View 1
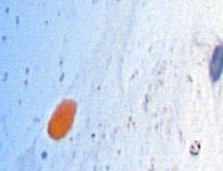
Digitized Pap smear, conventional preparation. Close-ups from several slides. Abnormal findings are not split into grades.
Screening result: unsuitable for assessment
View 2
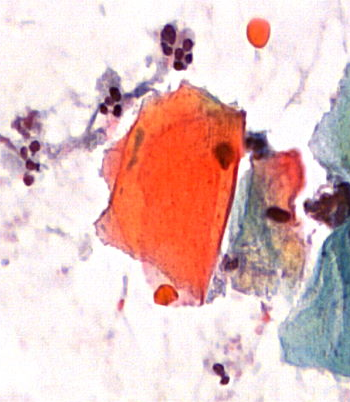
Screening result: negative for intraepithelial lesion or malignancy (NILM)